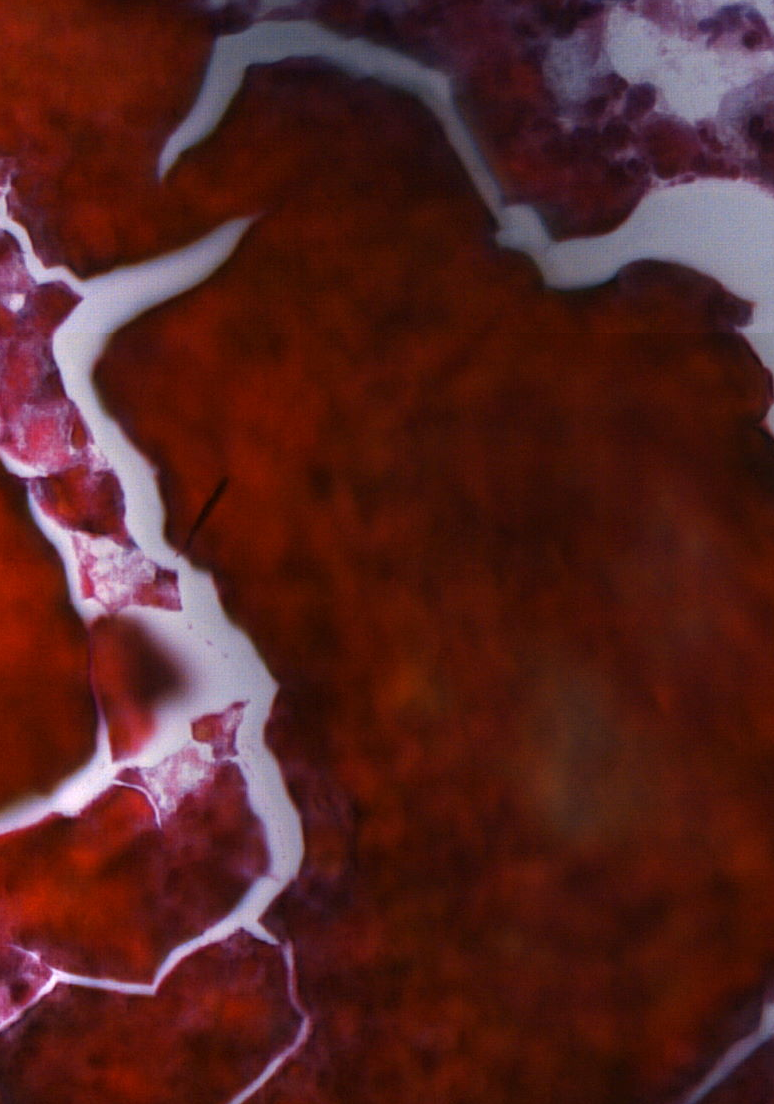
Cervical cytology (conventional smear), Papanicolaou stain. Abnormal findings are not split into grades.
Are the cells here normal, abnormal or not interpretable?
Read as not suitable for evaluation.